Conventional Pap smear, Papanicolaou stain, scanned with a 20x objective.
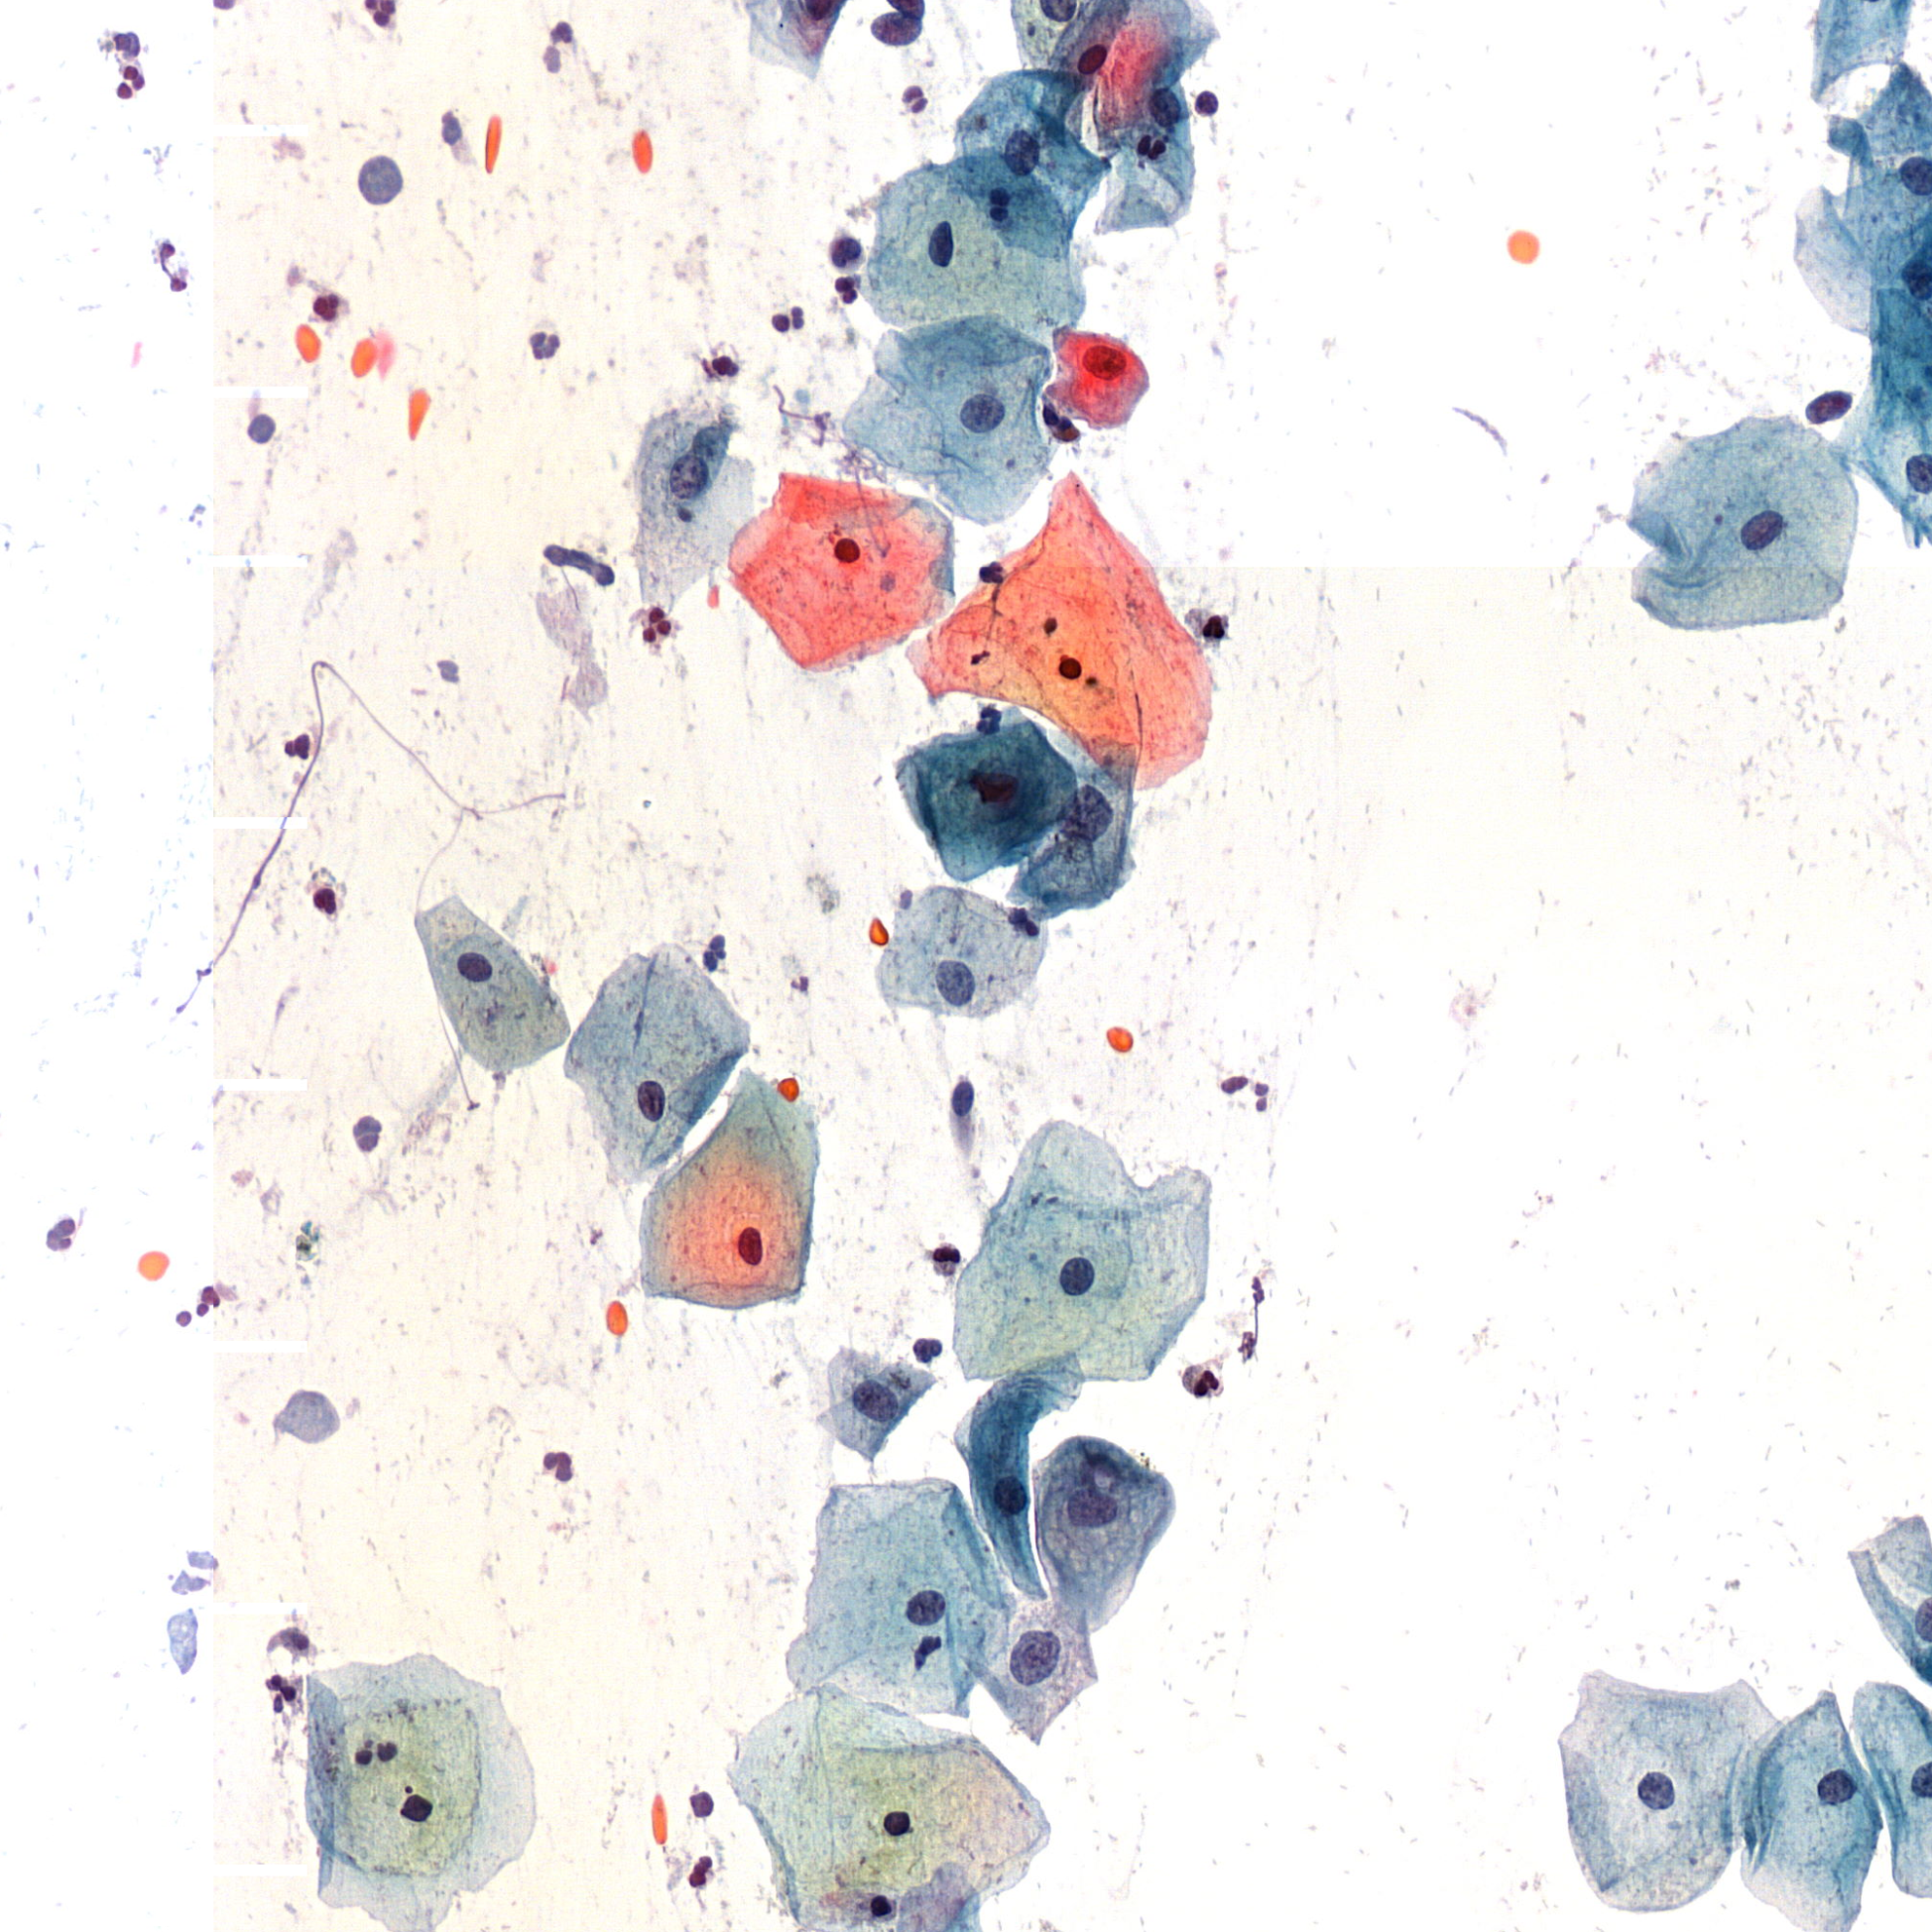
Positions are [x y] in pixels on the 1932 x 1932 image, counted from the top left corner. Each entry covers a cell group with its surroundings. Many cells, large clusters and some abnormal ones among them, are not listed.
1. No epithelial abnormality (NILM): [1740 528]
2. No epithelial abnormality (NILM): [951 952]
3. No epithelial abnormality (NILM): [728 1220]